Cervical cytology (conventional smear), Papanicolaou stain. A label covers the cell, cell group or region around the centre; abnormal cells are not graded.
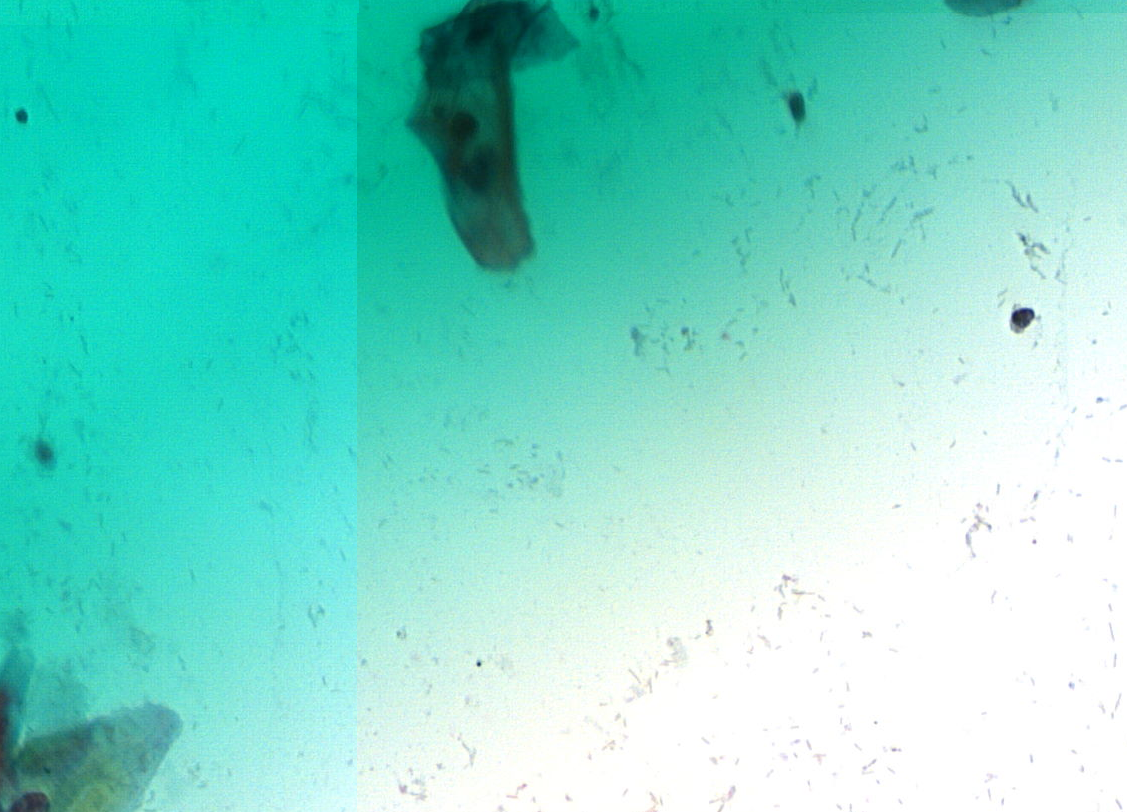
Screening result: unsuitable for assessment